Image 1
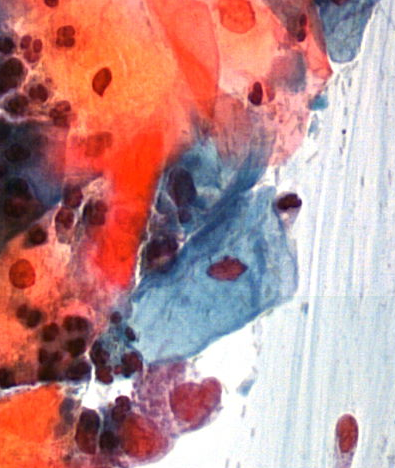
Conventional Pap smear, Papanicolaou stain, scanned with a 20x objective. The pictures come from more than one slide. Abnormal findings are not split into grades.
Normal cells (NILM).
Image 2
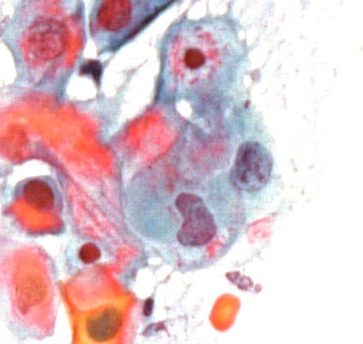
Read as abnormal epithelial cells.
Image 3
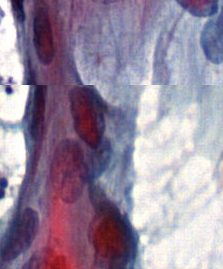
Abnormal epithelial cells.
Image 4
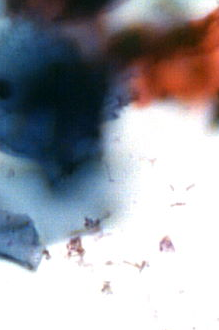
Interpretation: unsuitable for assessment.
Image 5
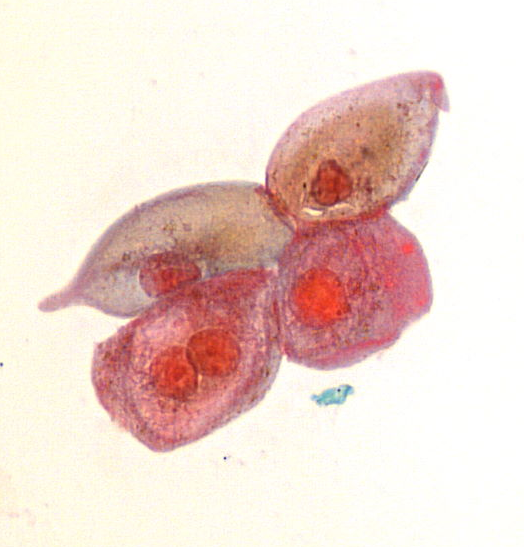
Interpretation: abnormal epithelial cells.
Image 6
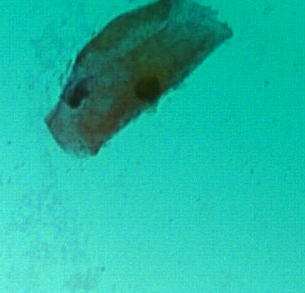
Normal cells (NILM).
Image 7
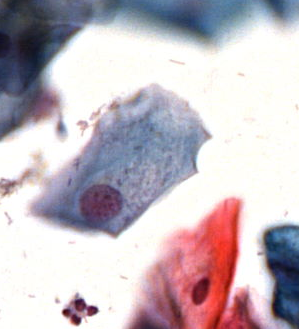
Interpretation: normal cells (NILM).
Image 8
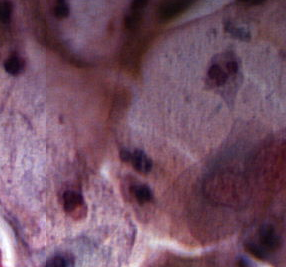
Interpretation: unsuitable for assessment.